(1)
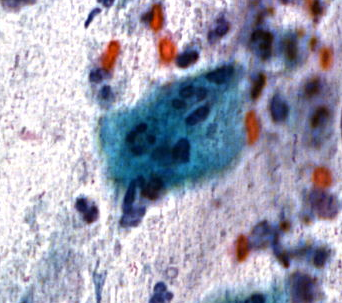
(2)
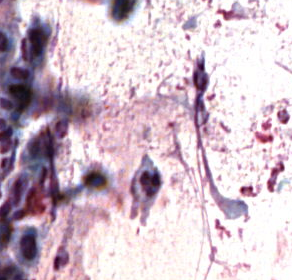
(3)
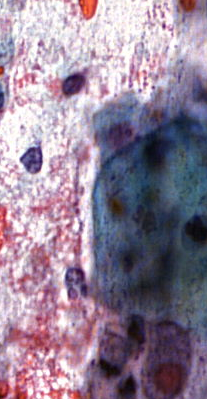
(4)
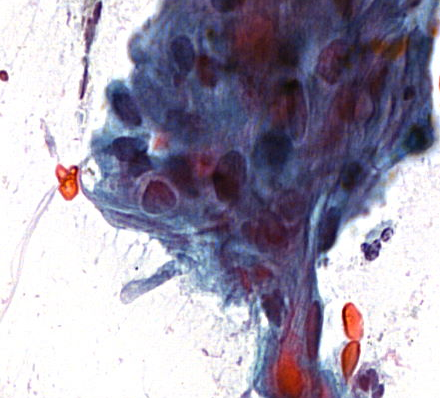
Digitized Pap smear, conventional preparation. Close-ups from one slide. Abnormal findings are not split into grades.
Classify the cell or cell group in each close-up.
Image 1: unsuitable for assessment
Image 2: unsuitable for assessment
Image 3: unsuitable for assessment
Image 4: abnormal epithelial cells